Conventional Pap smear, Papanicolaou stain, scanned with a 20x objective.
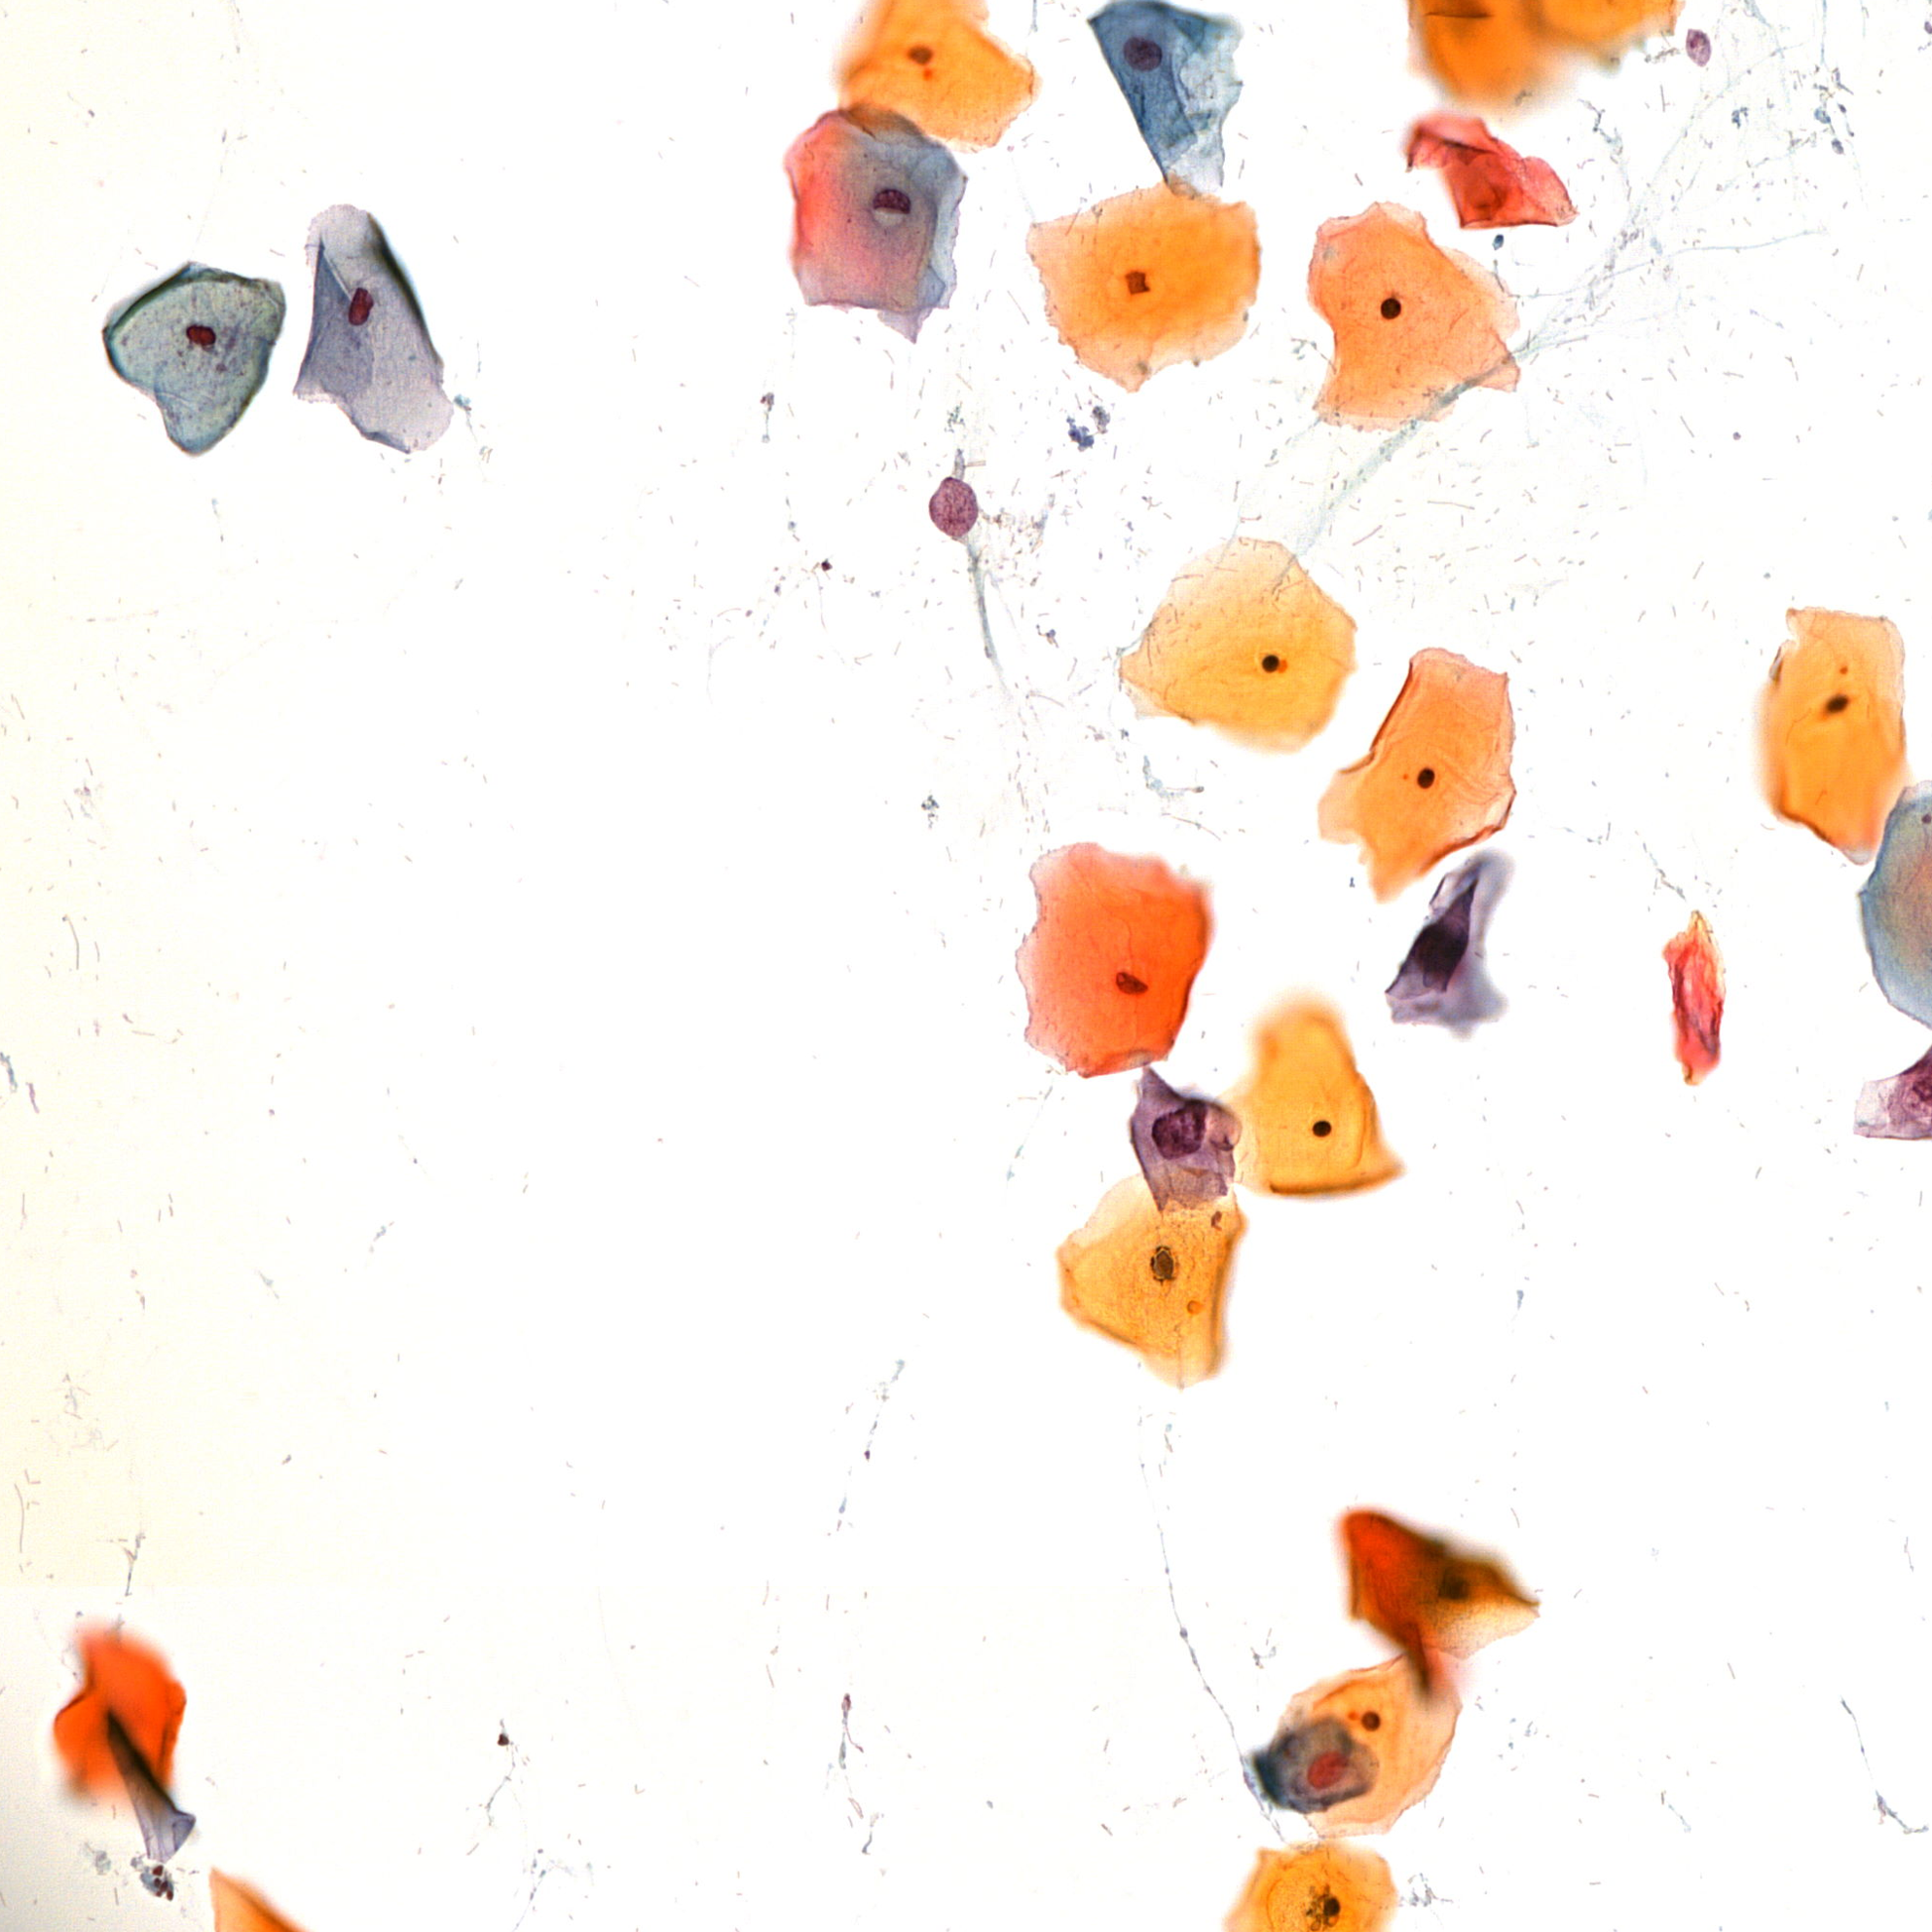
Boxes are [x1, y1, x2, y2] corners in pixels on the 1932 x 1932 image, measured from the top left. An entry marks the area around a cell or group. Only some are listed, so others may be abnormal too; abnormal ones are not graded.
- [1305, 816, 1578, 1110]: abnormal cells (epithelial cell abnormality)